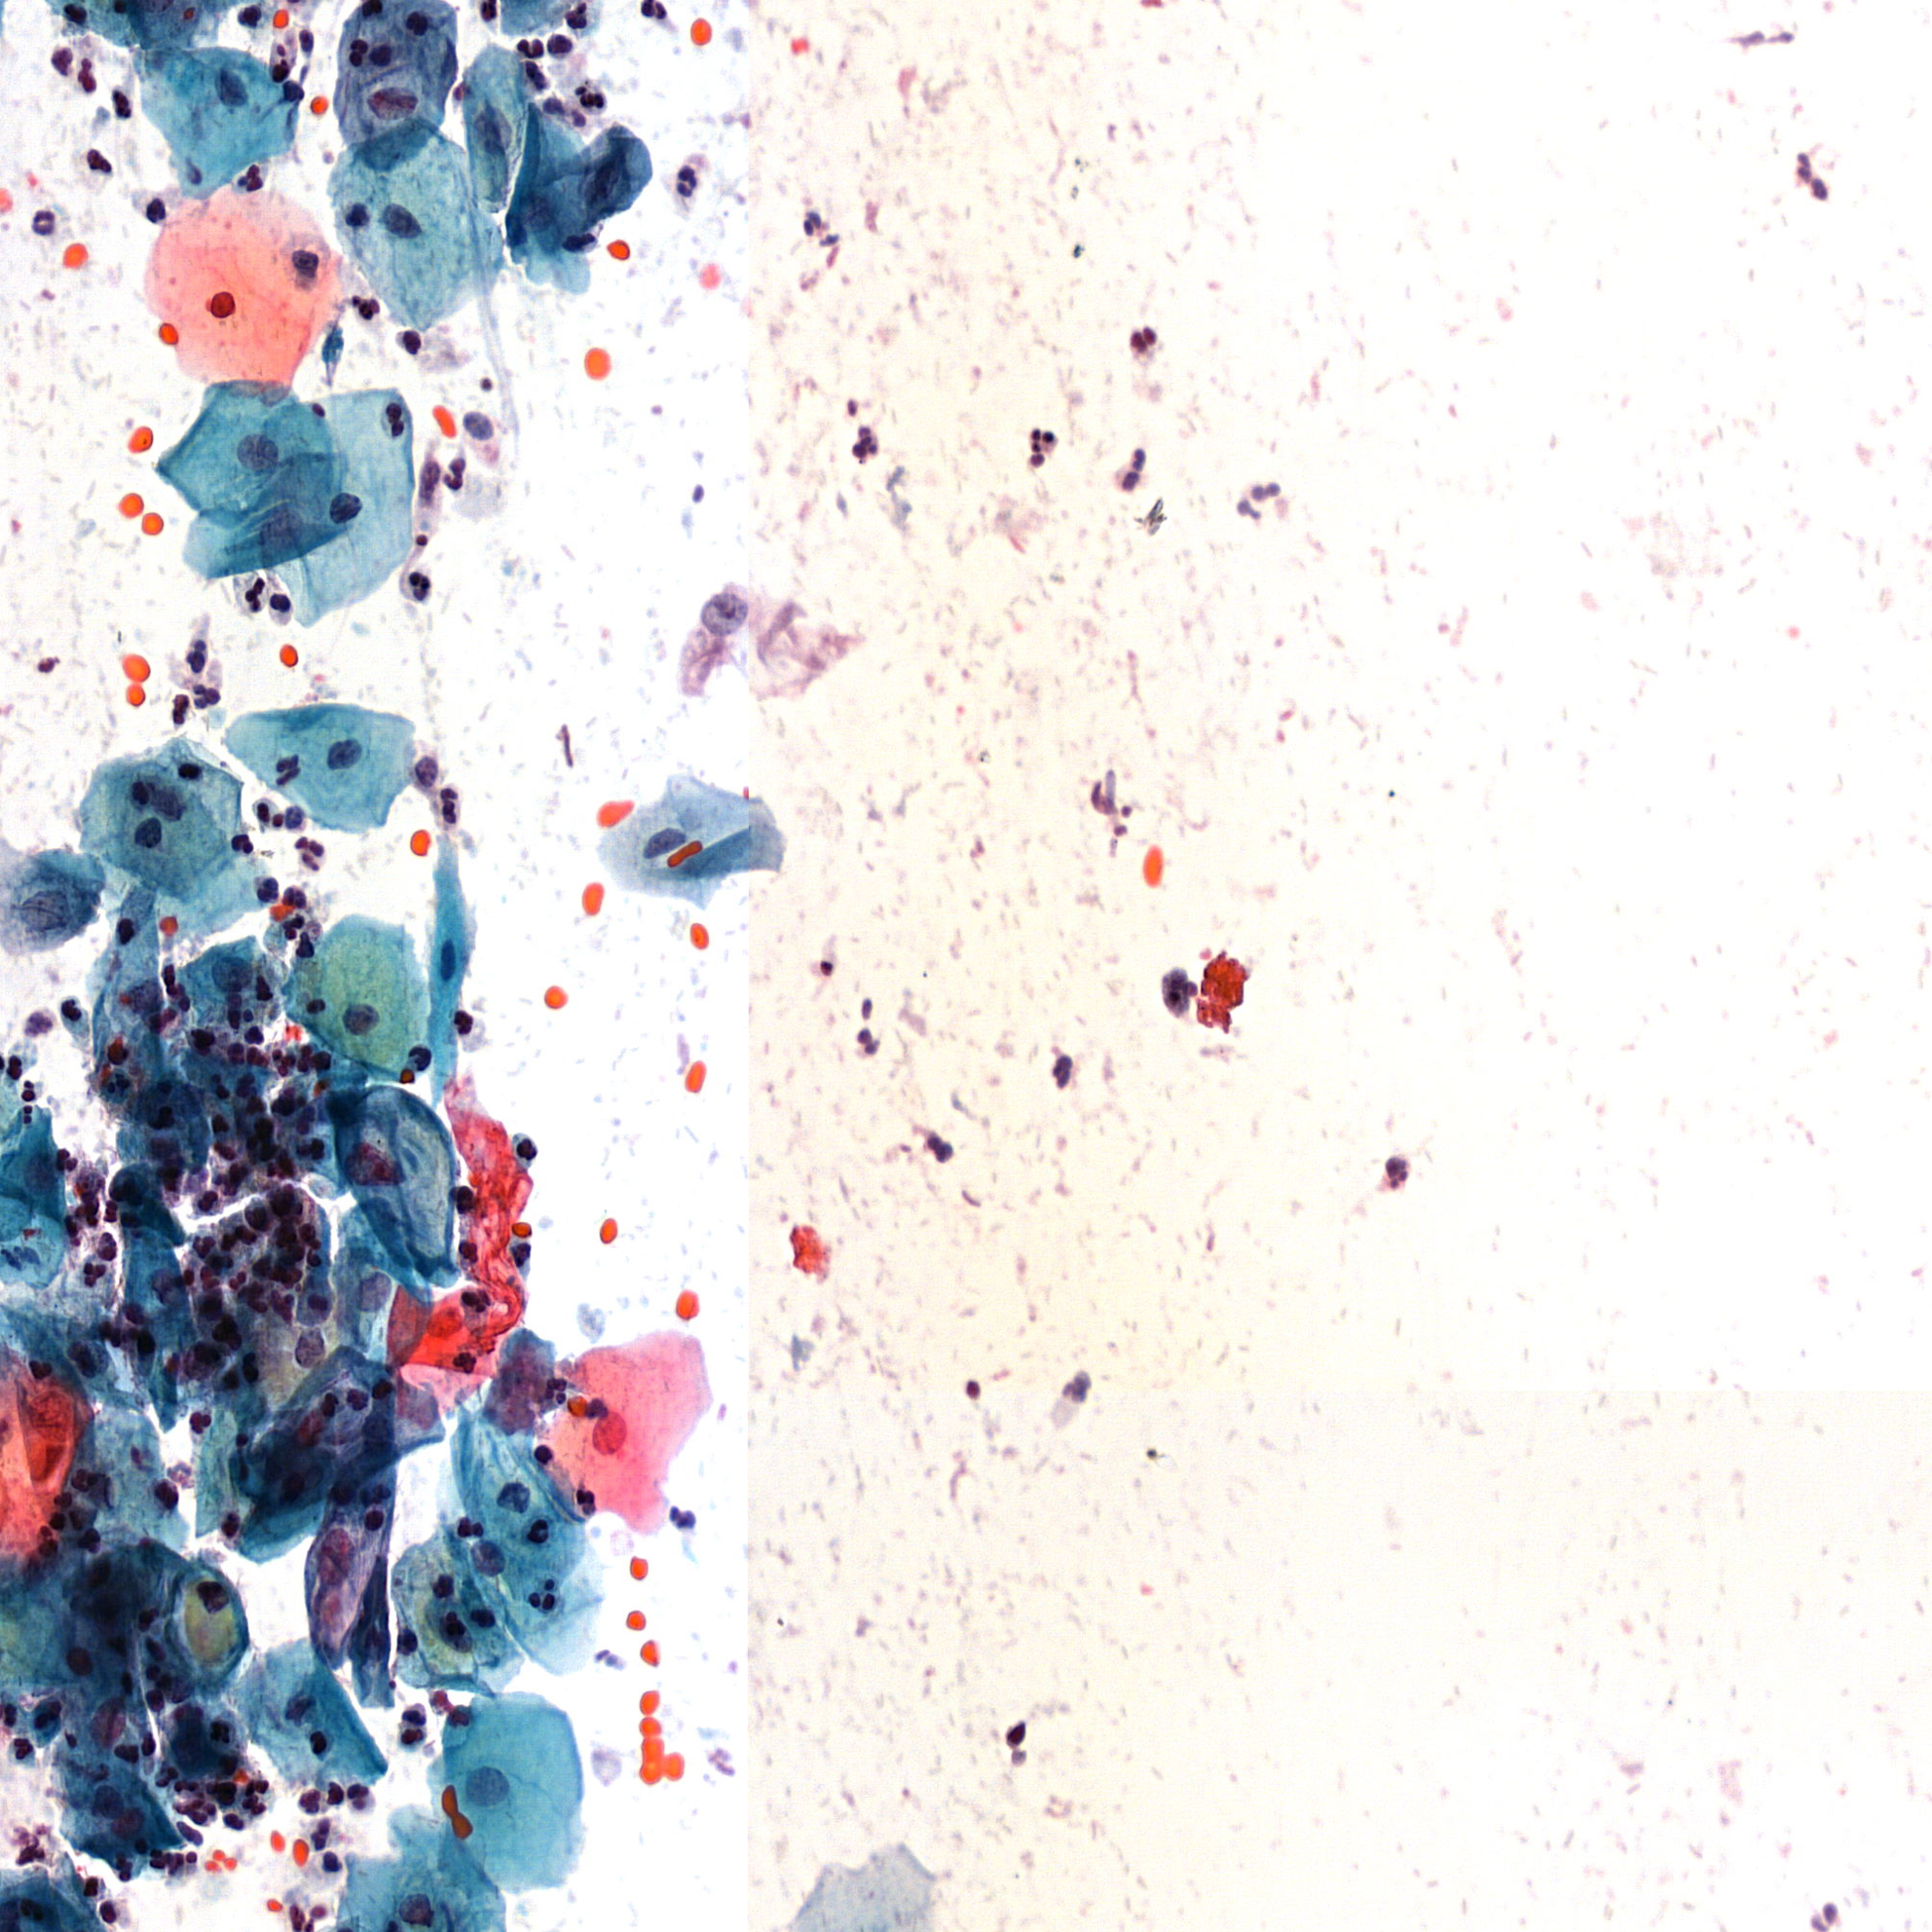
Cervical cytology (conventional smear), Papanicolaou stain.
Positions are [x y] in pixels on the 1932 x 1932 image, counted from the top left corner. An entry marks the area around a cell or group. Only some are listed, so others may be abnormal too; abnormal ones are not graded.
Normal cells (NILM) at [492 207]
Normal cells (NILM) at [238 287]
Normal cells (NILM) at [293 490]
Normal cells (NILM) at [325 768]
Normal cells (NILM) at [694 839]
Normal cells (NILM) at [376 999]
Epithelial cell abnormality at [393 1177]
Normal cells (NILM) at [323 1450]
Normal cells (NILM) at [310 1721]